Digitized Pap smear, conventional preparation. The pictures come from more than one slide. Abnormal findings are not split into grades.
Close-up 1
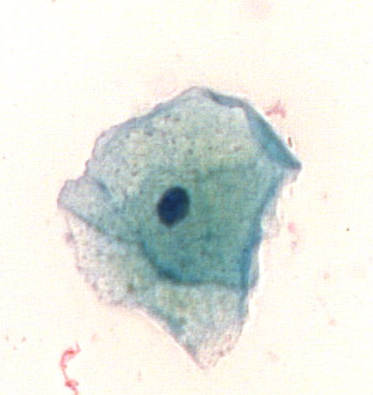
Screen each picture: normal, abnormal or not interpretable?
Classified as normal, NILM.
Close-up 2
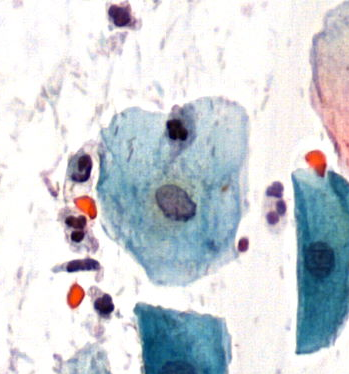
Read as normal, NILM.
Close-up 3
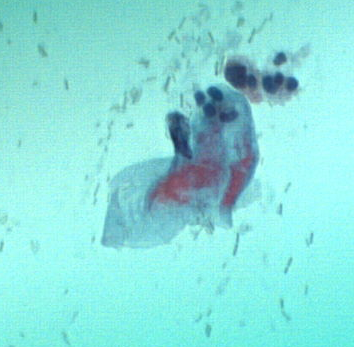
Classified as not interpretable.